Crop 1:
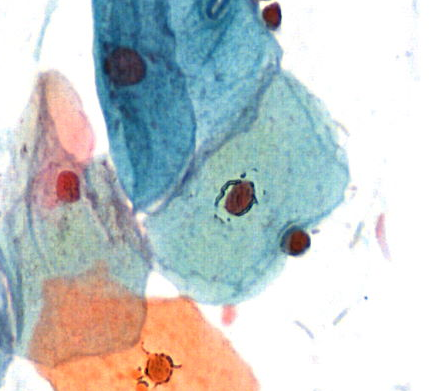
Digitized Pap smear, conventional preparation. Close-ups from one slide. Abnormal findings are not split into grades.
Screening result: no epithelial abnormality (NILM)
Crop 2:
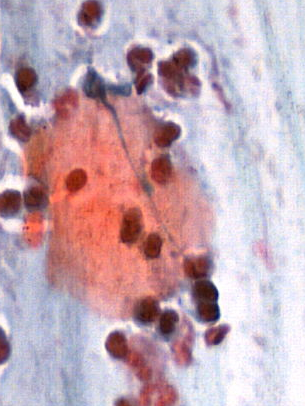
Screening result: no epithelial abnormality (NILM)
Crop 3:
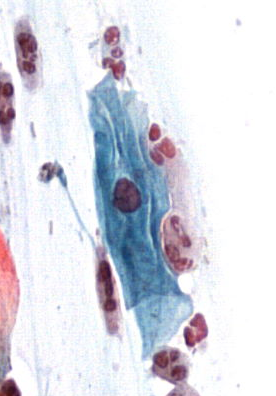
Screening result: no epithelial abnormality (NILM)
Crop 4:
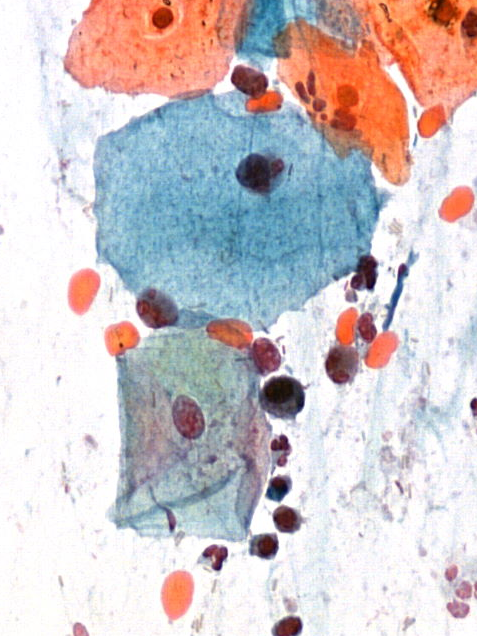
Screening result: no epithelial abnormality (NILM)
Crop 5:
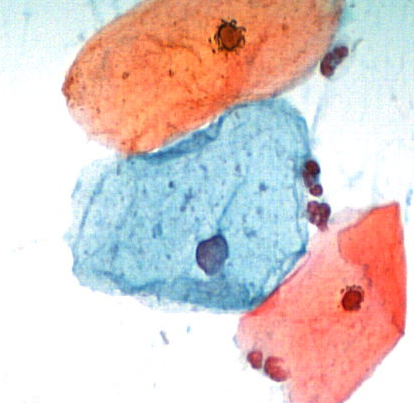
Screening result: no epithelial abnormality (NILM)
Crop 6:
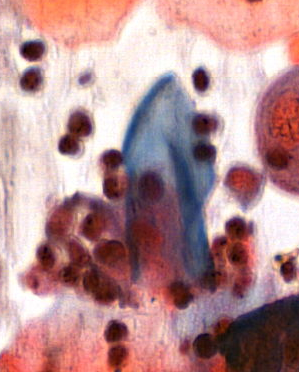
Screening result: unsuitable for assessment
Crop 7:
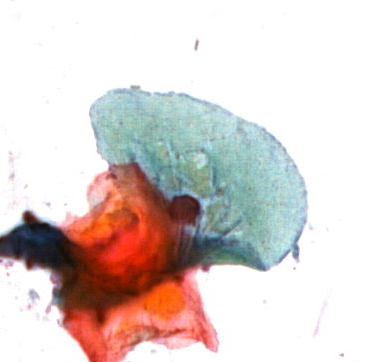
Screening result: no epithelial abnormality (NILM)
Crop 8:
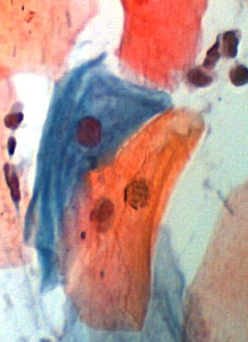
Screening result: no epithelial abnormality (NILM)